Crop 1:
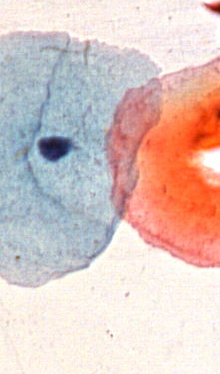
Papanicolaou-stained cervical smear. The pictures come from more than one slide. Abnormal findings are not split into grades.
Interpretation: normal, NILM.
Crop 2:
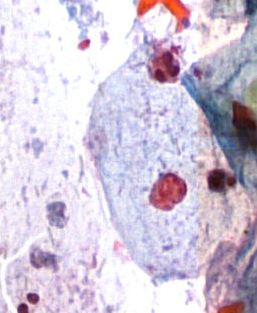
Abnormal cells (epithelial cell abnormality).
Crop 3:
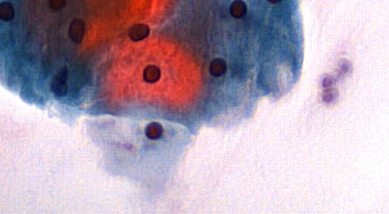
Classified as normal, NILM.
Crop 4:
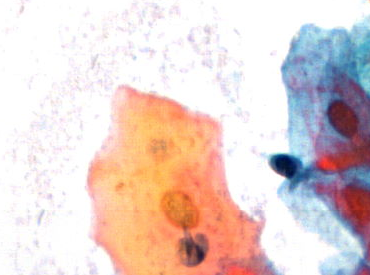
Seen here: normal, NILM.
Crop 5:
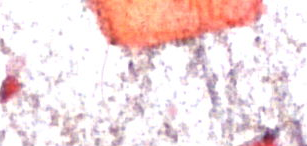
Interpretation: not interpretable.